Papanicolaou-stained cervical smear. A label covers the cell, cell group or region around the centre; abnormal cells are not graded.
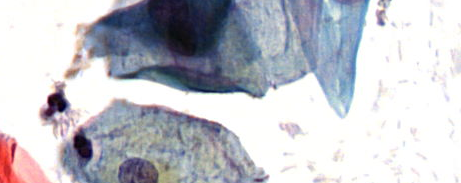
Seen here: unsuitable for assessment.